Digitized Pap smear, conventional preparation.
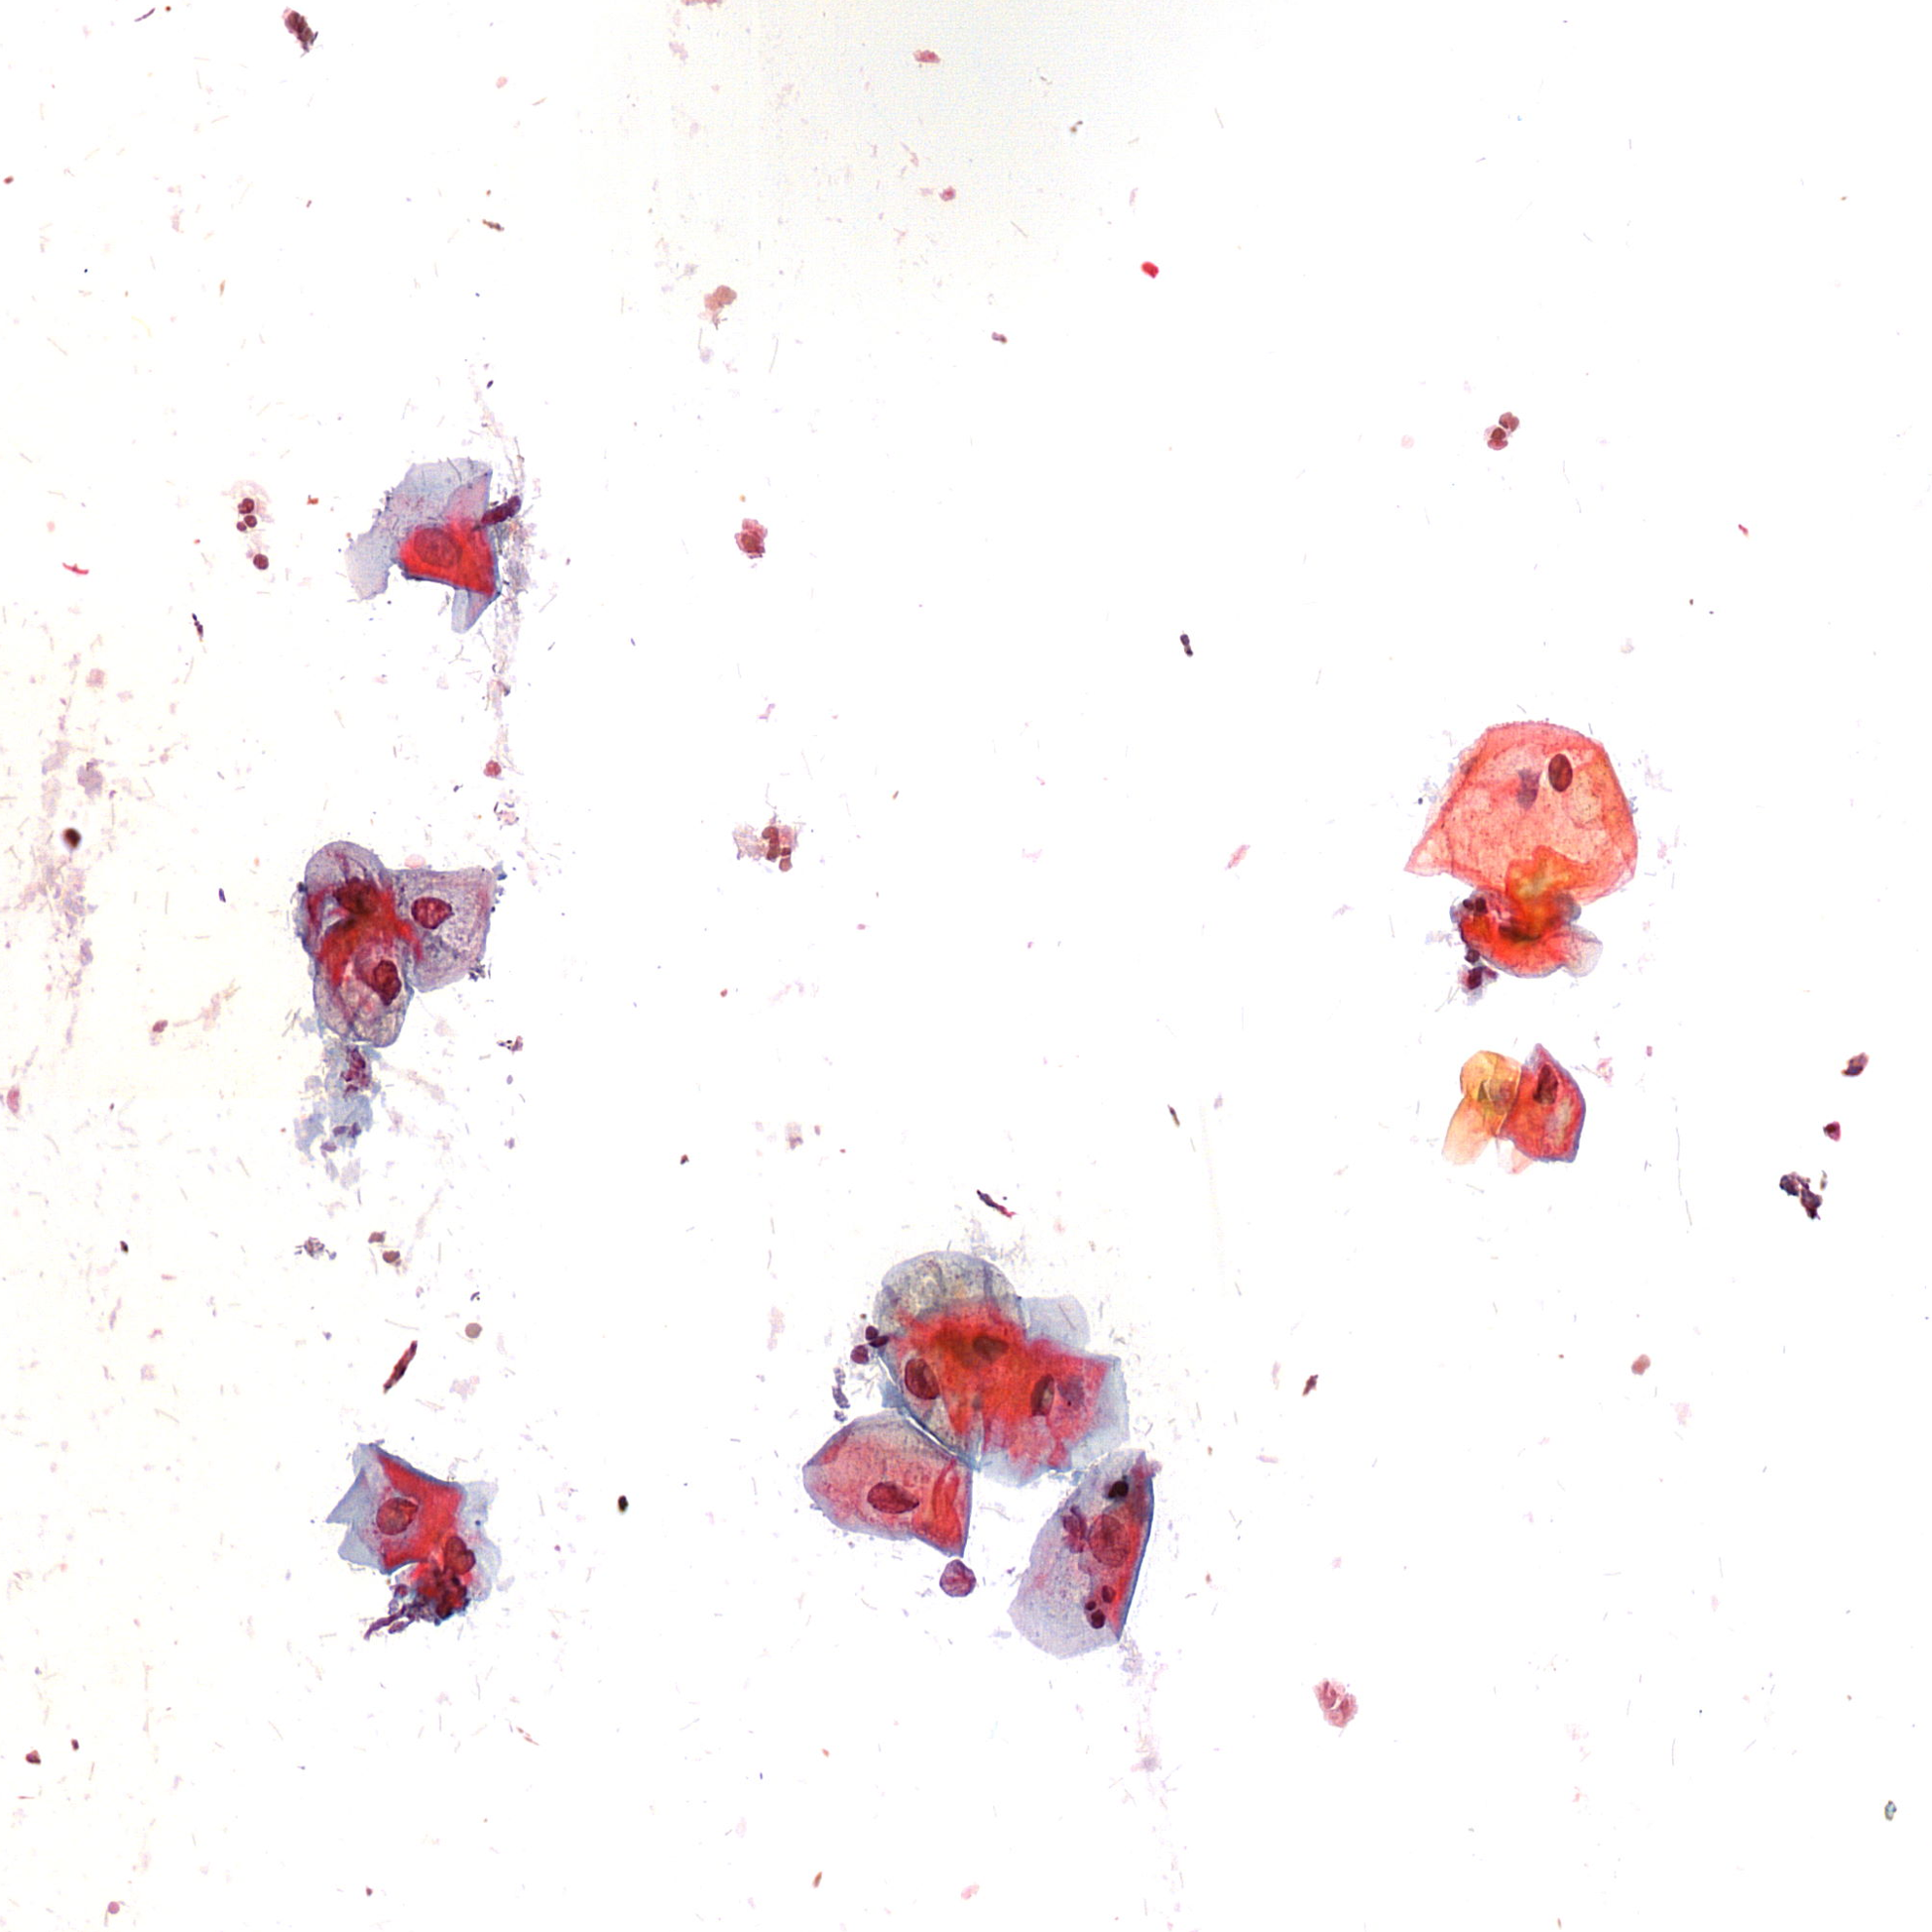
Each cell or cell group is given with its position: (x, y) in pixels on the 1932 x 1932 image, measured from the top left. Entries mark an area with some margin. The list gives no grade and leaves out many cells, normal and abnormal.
1. Normal cells (NILM): (430, 524)
2. Abnormal cells (epithelial cell abnormality): (397, 942)
3. Abnormal cells (epithelial cell abnormality): (998, 1363)
4. Normal cells (NILM): (888, 1482)
5. Normal cells (NILM): (411, 1535)
6. Normal cells (NILM): (1084, 1556)